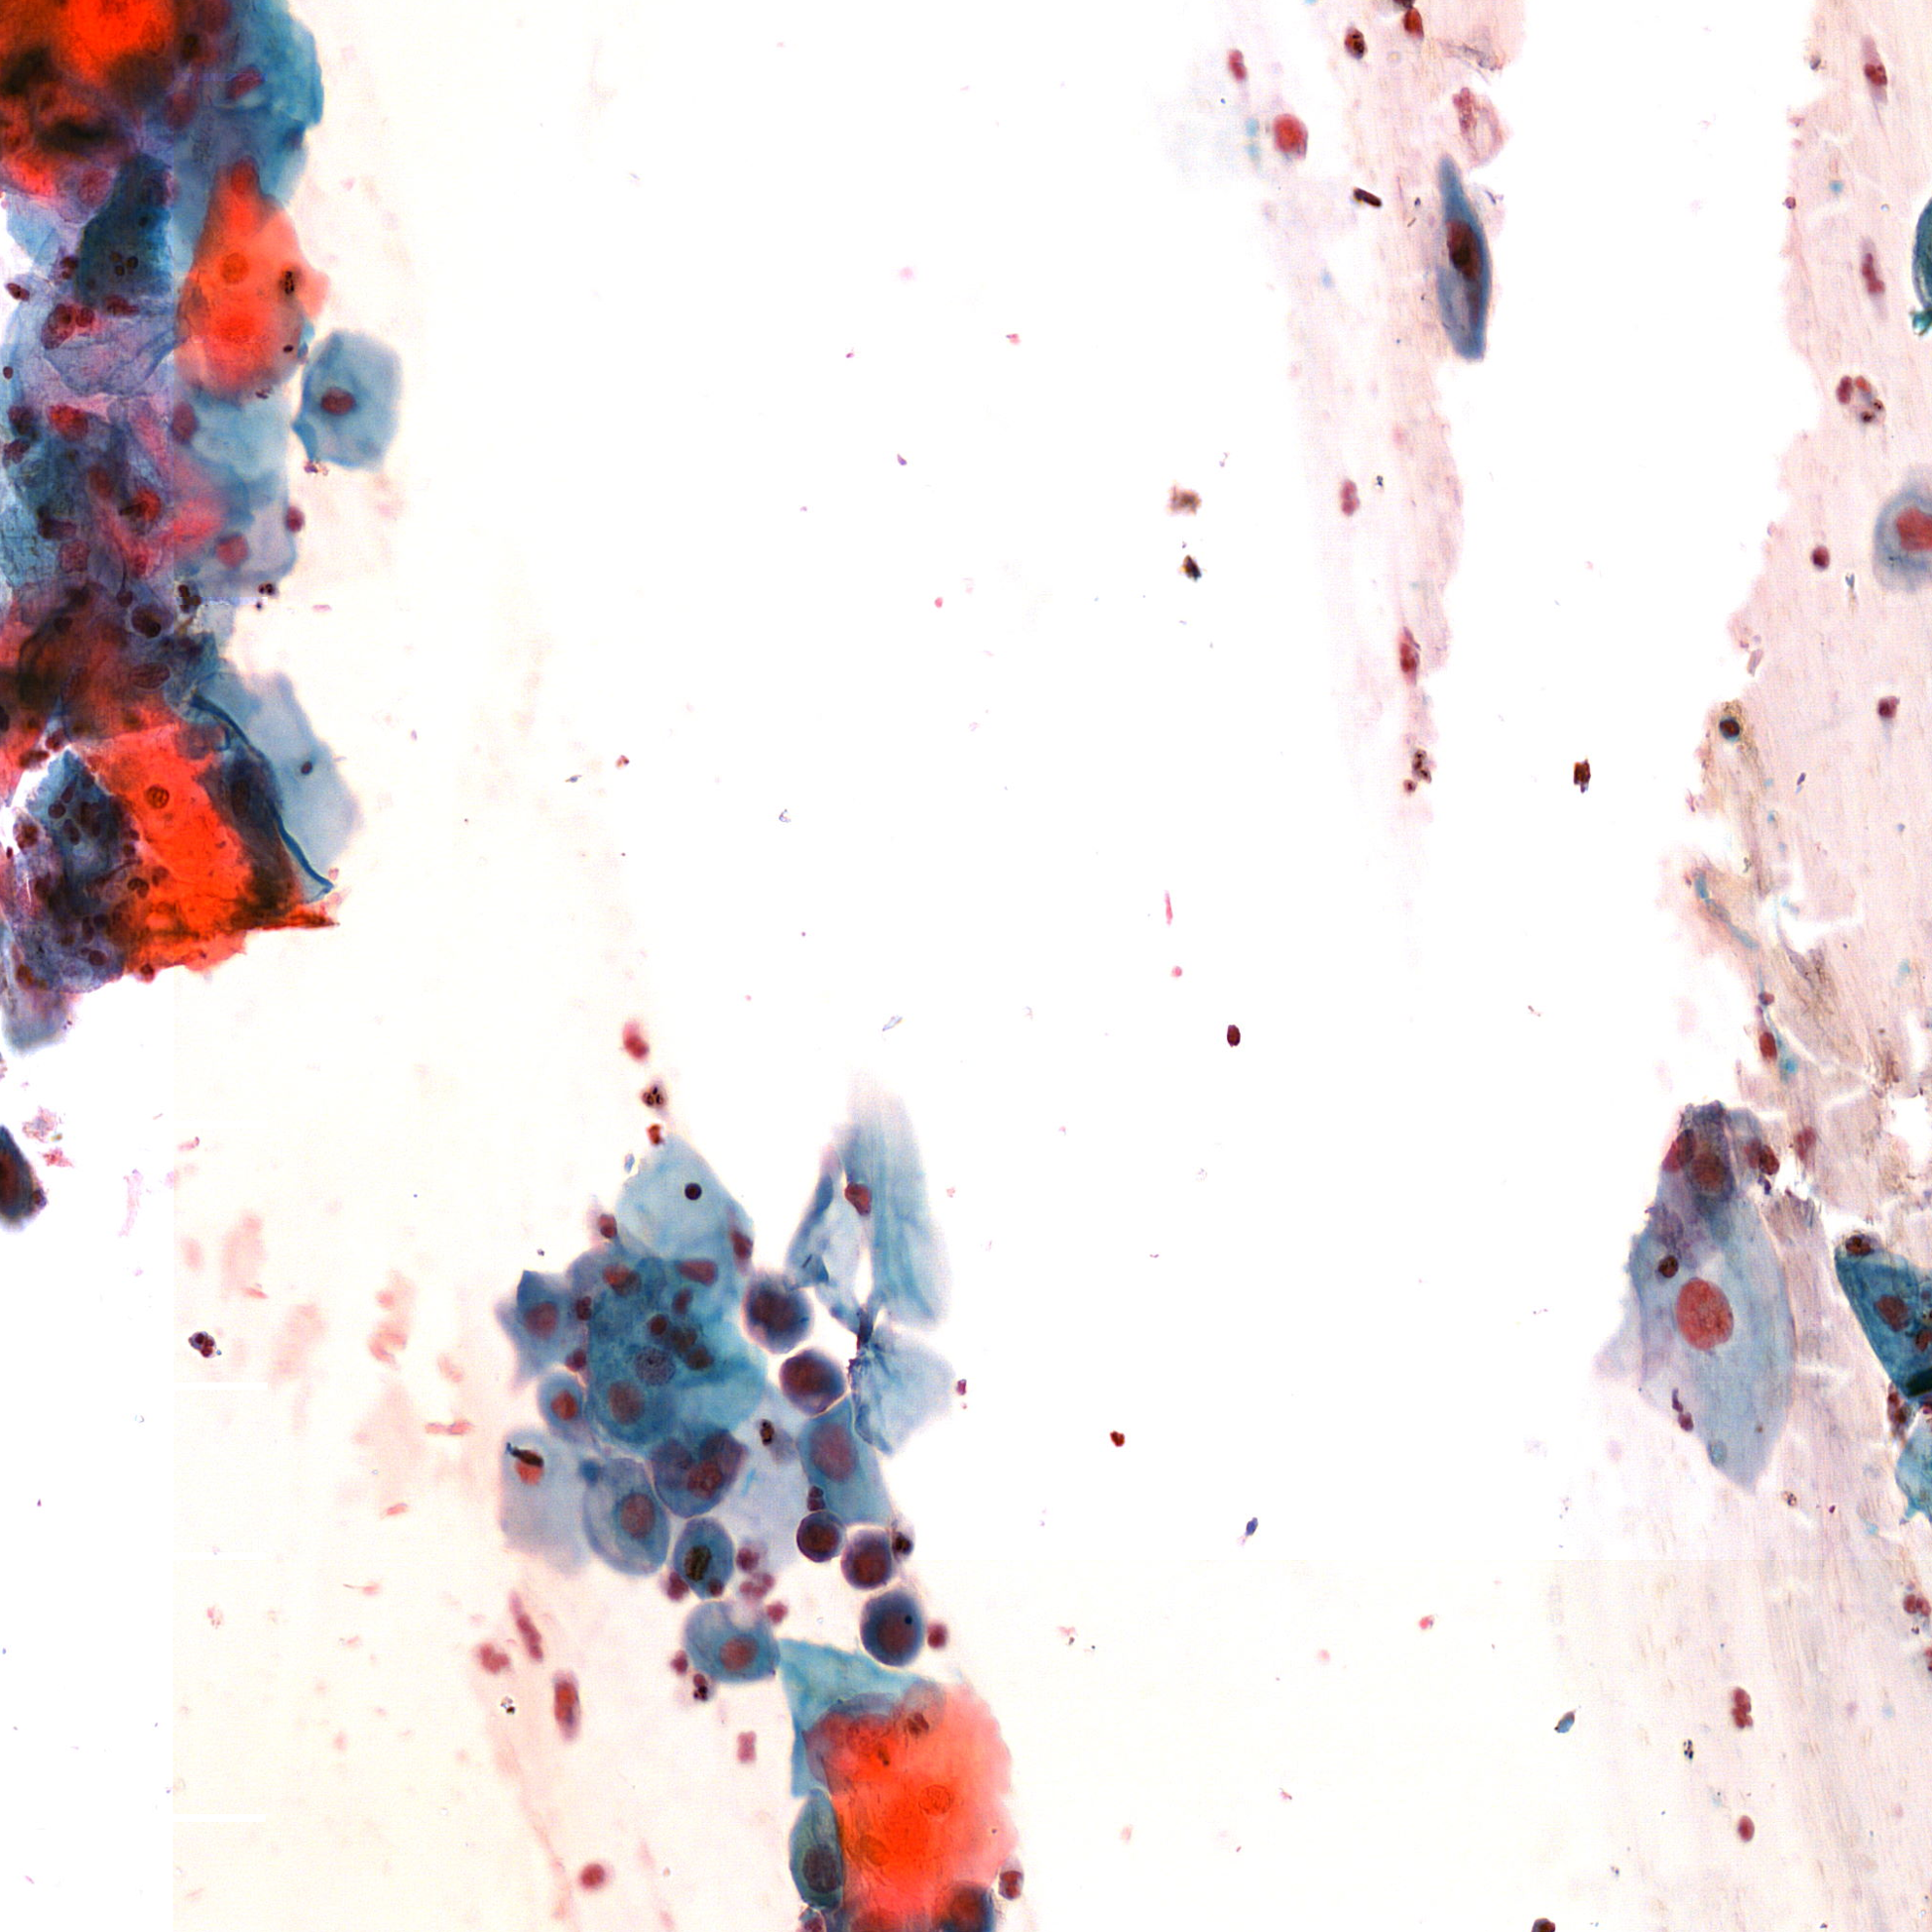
Cervical cytology (conventional smear), Papanicolaou stain.
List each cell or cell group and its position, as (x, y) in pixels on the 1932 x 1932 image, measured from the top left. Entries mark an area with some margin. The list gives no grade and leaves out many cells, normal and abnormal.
1. Normal, NILM: (344, 407)
2. Normal, NILM: (241, 502)
3. Normal, NILM: (202, 839)
4. Normal, NILM: (1900, 1287)
5. Normal, NILM: (906, 1767)